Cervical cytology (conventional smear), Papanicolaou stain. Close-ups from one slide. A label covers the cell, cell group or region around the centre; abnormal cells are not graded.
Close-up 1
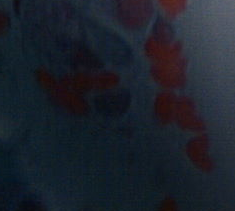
Interpretation: not interpretable.
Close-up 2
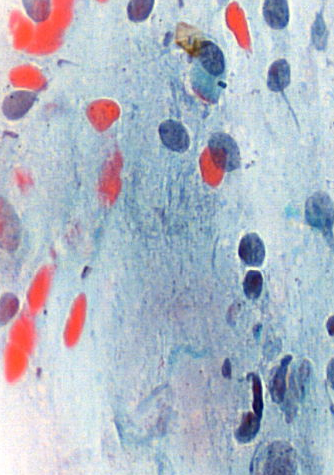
Not interpretable.
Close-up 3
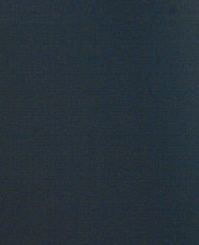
Read as not interpretable.
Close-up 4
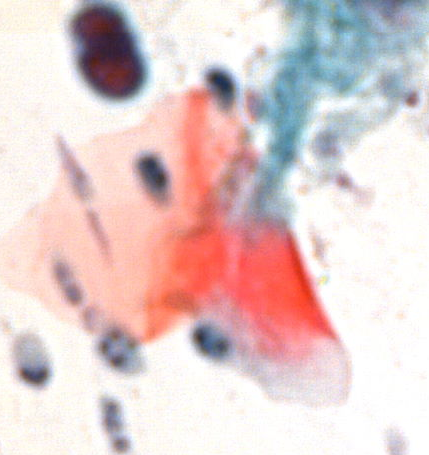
Interpretation: abnormal cells (epithelial cell abnormality).
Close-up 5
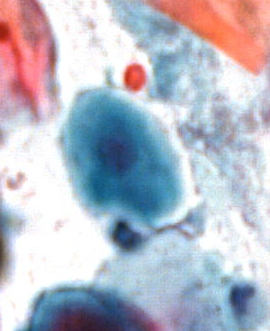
Interpretation: negative for intraepithelial lesion or malignancy (NILM).